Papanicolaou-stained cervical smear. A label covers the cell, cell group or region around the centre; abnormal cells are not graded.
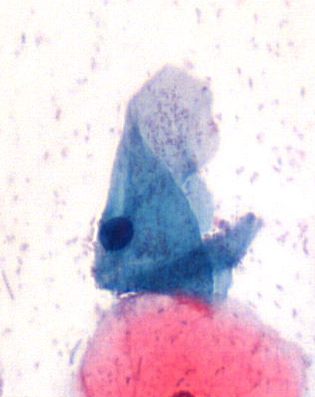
No epithelial abnormality (NILM).